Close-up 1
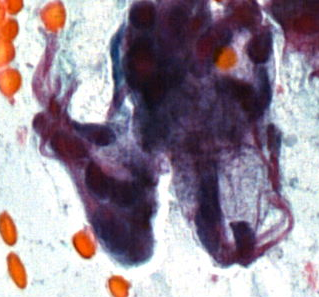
Digitized Pap smear, conventional preparation.
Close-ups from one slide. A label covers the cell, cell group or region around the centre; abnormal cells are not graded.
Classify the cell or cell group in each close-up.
Classified as abnormal cells (epithelial cell abnormality).
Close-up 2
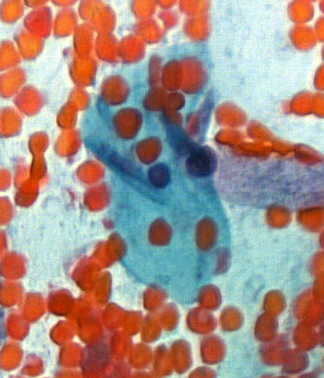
No epithelial abnormality (NILM).
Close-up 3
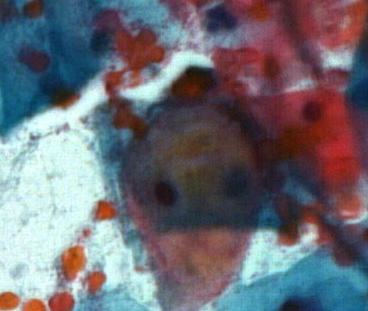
Classified as no epithelial abnormality (NILM).